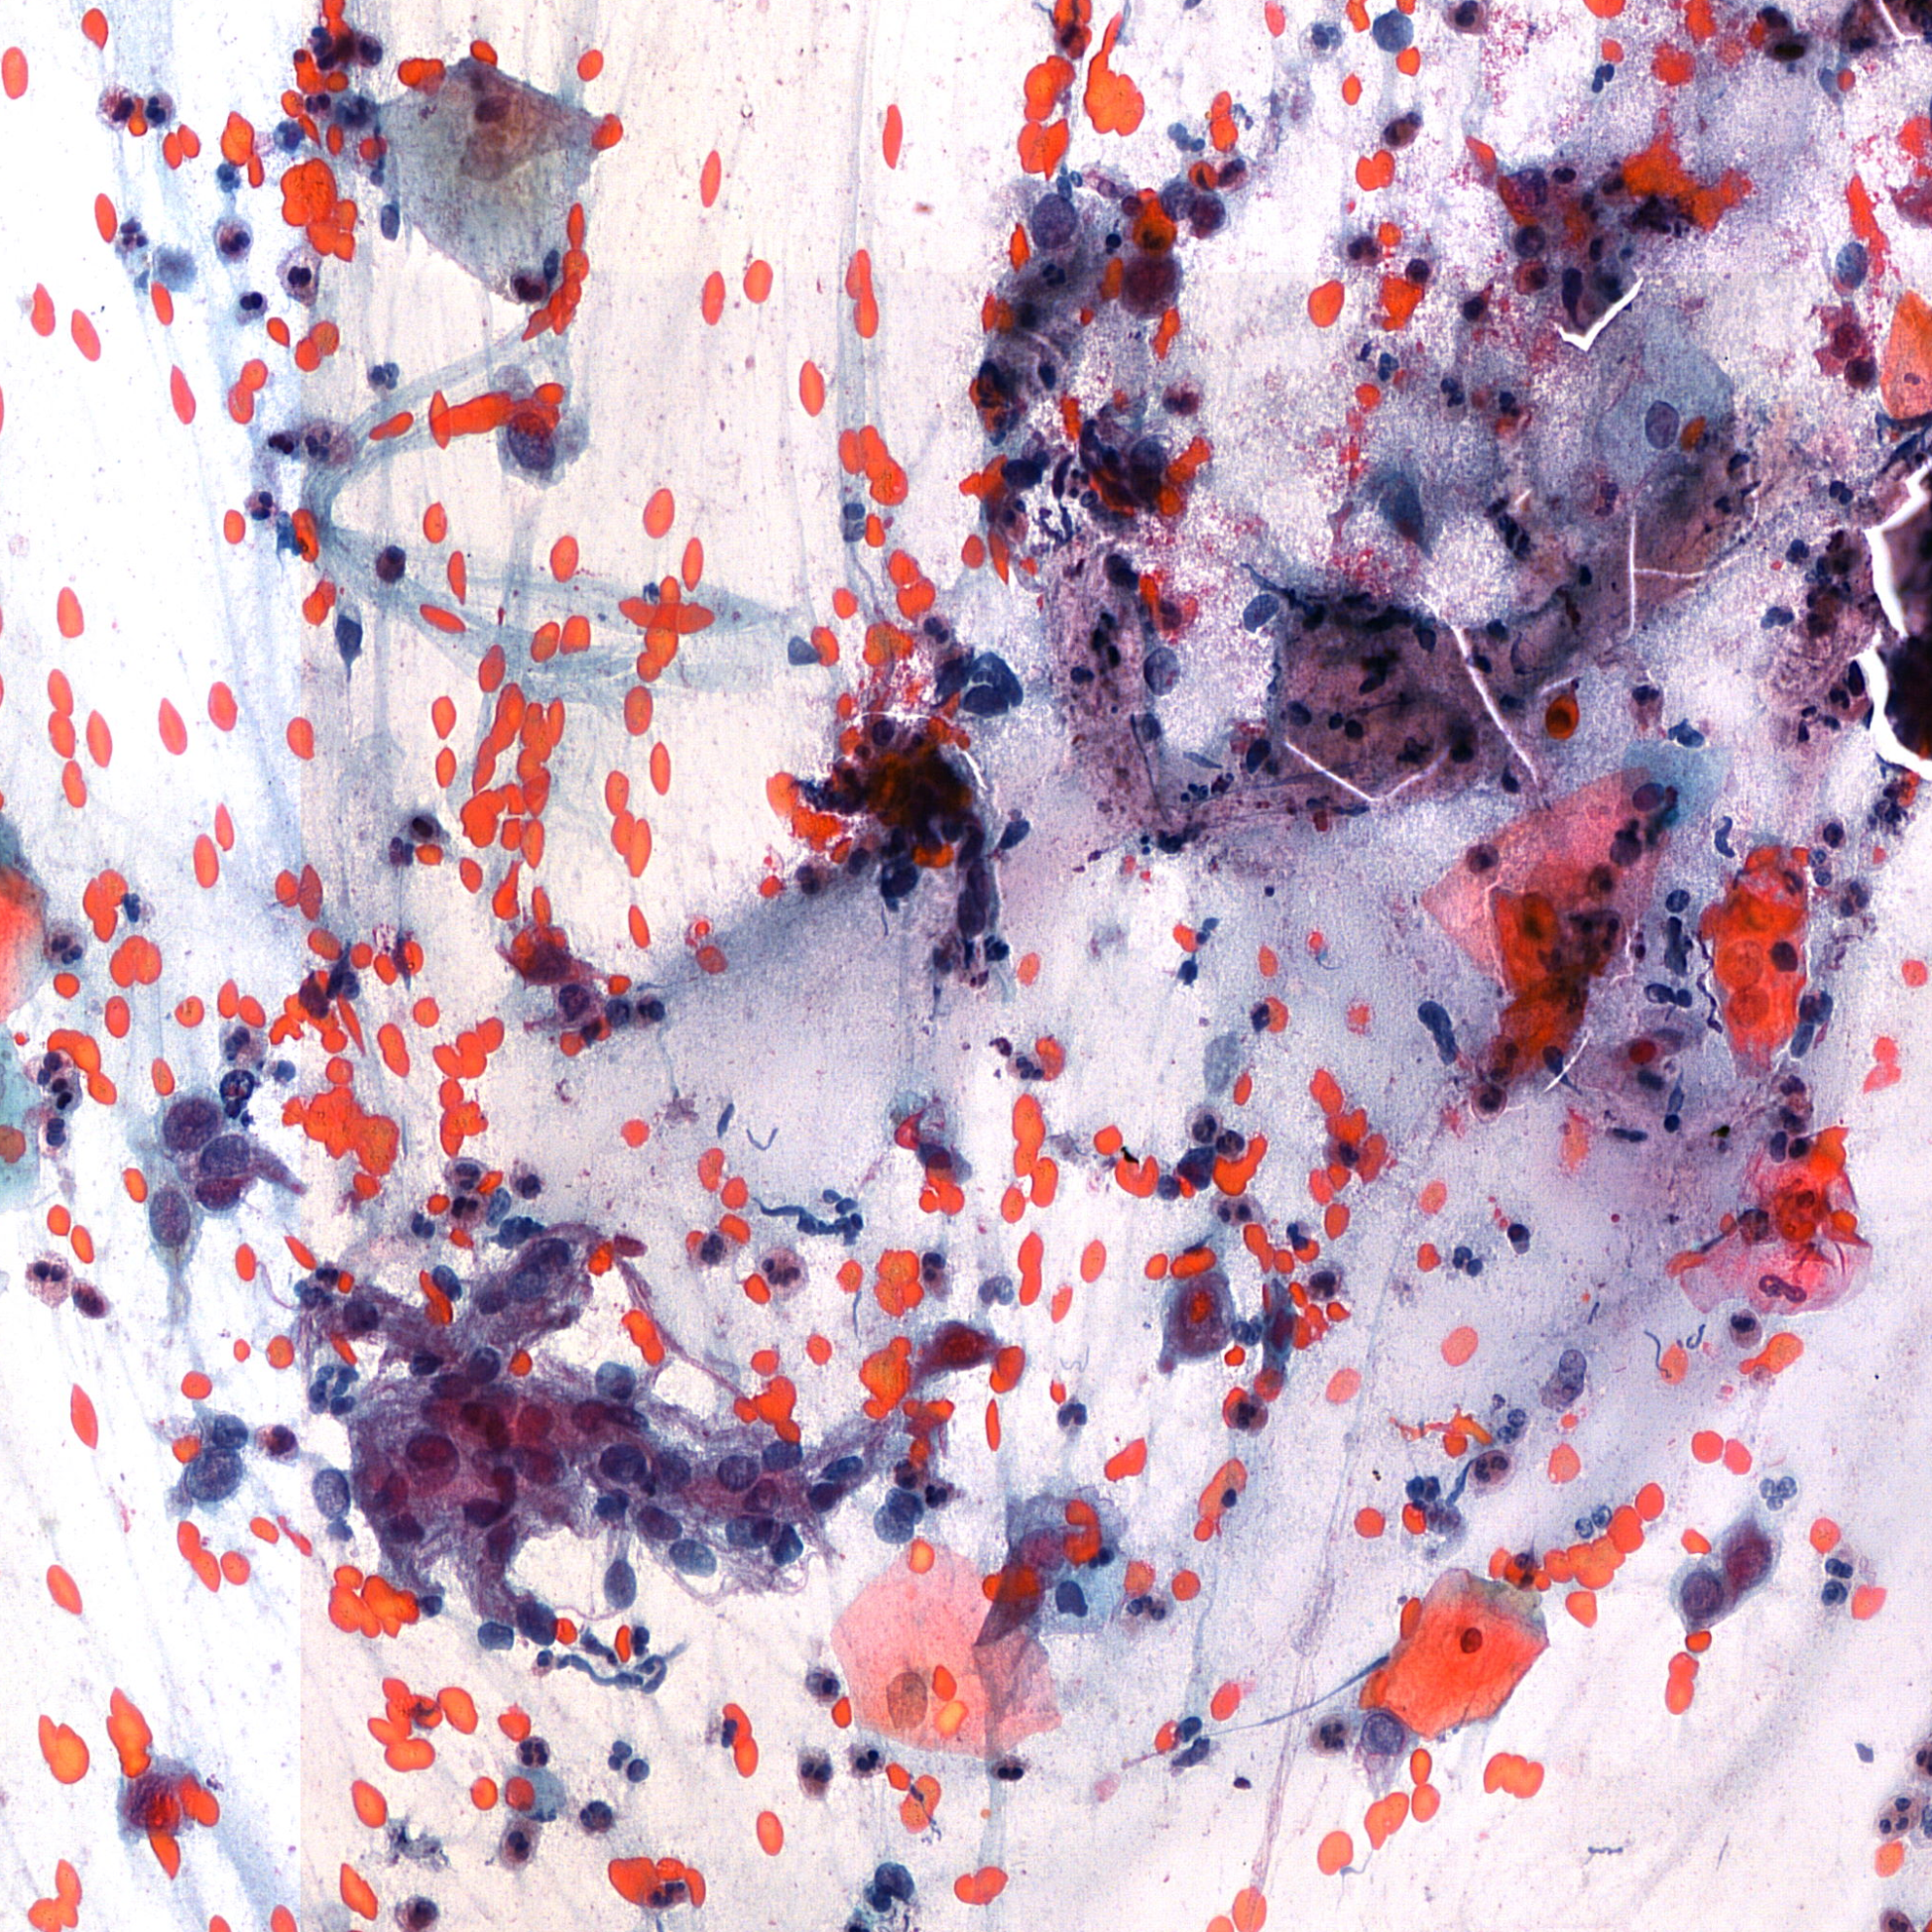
Papanicolaou-stained cervical smear.
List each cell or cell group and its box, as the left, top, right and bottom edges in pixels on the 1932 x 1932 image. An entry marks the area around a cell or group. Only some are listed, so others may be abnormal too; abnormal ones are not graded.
Abnormal epithelial cells: left=1590, top=766, right=1912, bottom=1131; left=58, top=1089, right=292, bottom=1334
Normal cells (NILM): left=366, top=0, right=643, bottom=220